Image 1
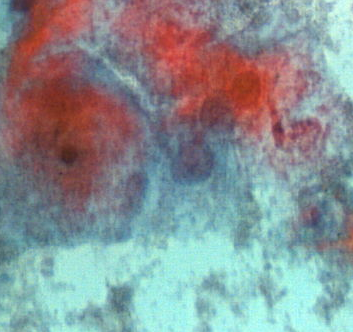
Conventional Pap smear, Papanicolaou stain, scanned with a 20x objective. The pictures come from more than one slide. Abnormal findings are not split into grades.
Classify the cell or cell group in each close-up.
Seen here: not suitable for evaluation.
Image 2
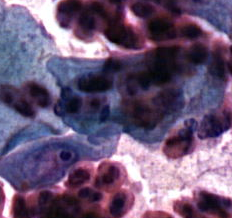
Read as not suitable for evaluation.
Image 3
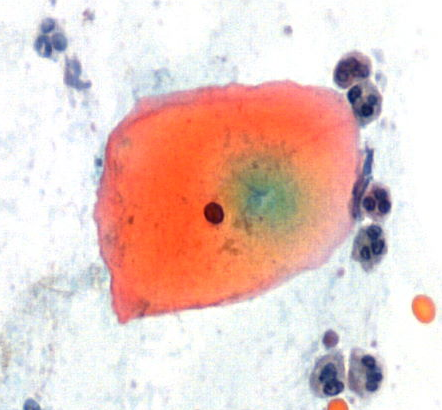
Classified as no epithelial abnormality (NILM).
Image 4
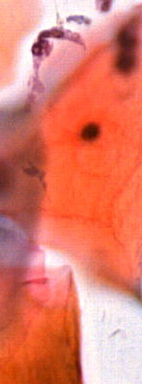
No epithelial abnormality (NILM).